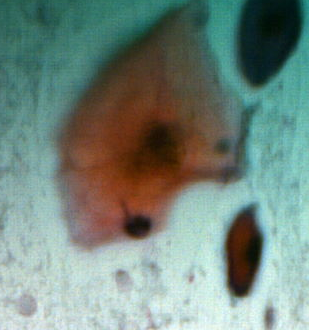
Cervical cytology (conventional smear), Papanicolaou stain.
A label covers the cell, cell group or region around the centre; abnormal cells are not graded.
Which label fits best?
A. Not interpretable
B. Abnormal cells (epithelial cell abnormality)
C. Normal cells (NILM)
A. Not interpretable